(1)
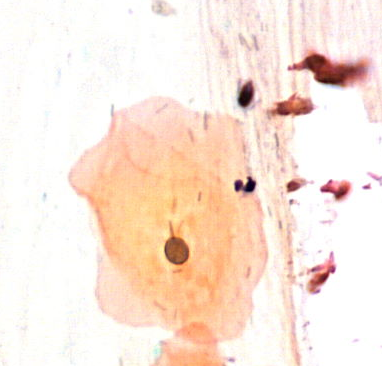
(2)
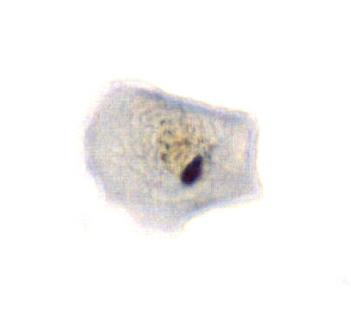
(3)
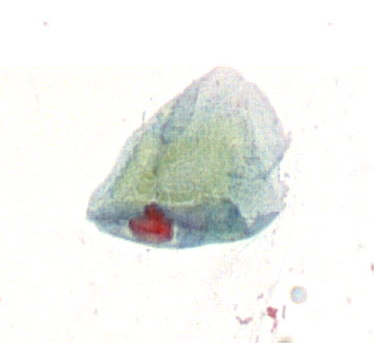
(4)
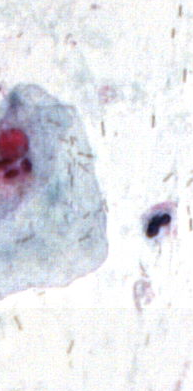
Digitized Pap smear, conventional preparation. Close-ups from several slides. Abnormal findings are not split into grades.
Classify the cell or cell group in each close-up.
Image 1: normal cells (NILM)
Image 2: normal cells (NILM)
Image 3: normal cells (NILM)
Image 4: not interpretable